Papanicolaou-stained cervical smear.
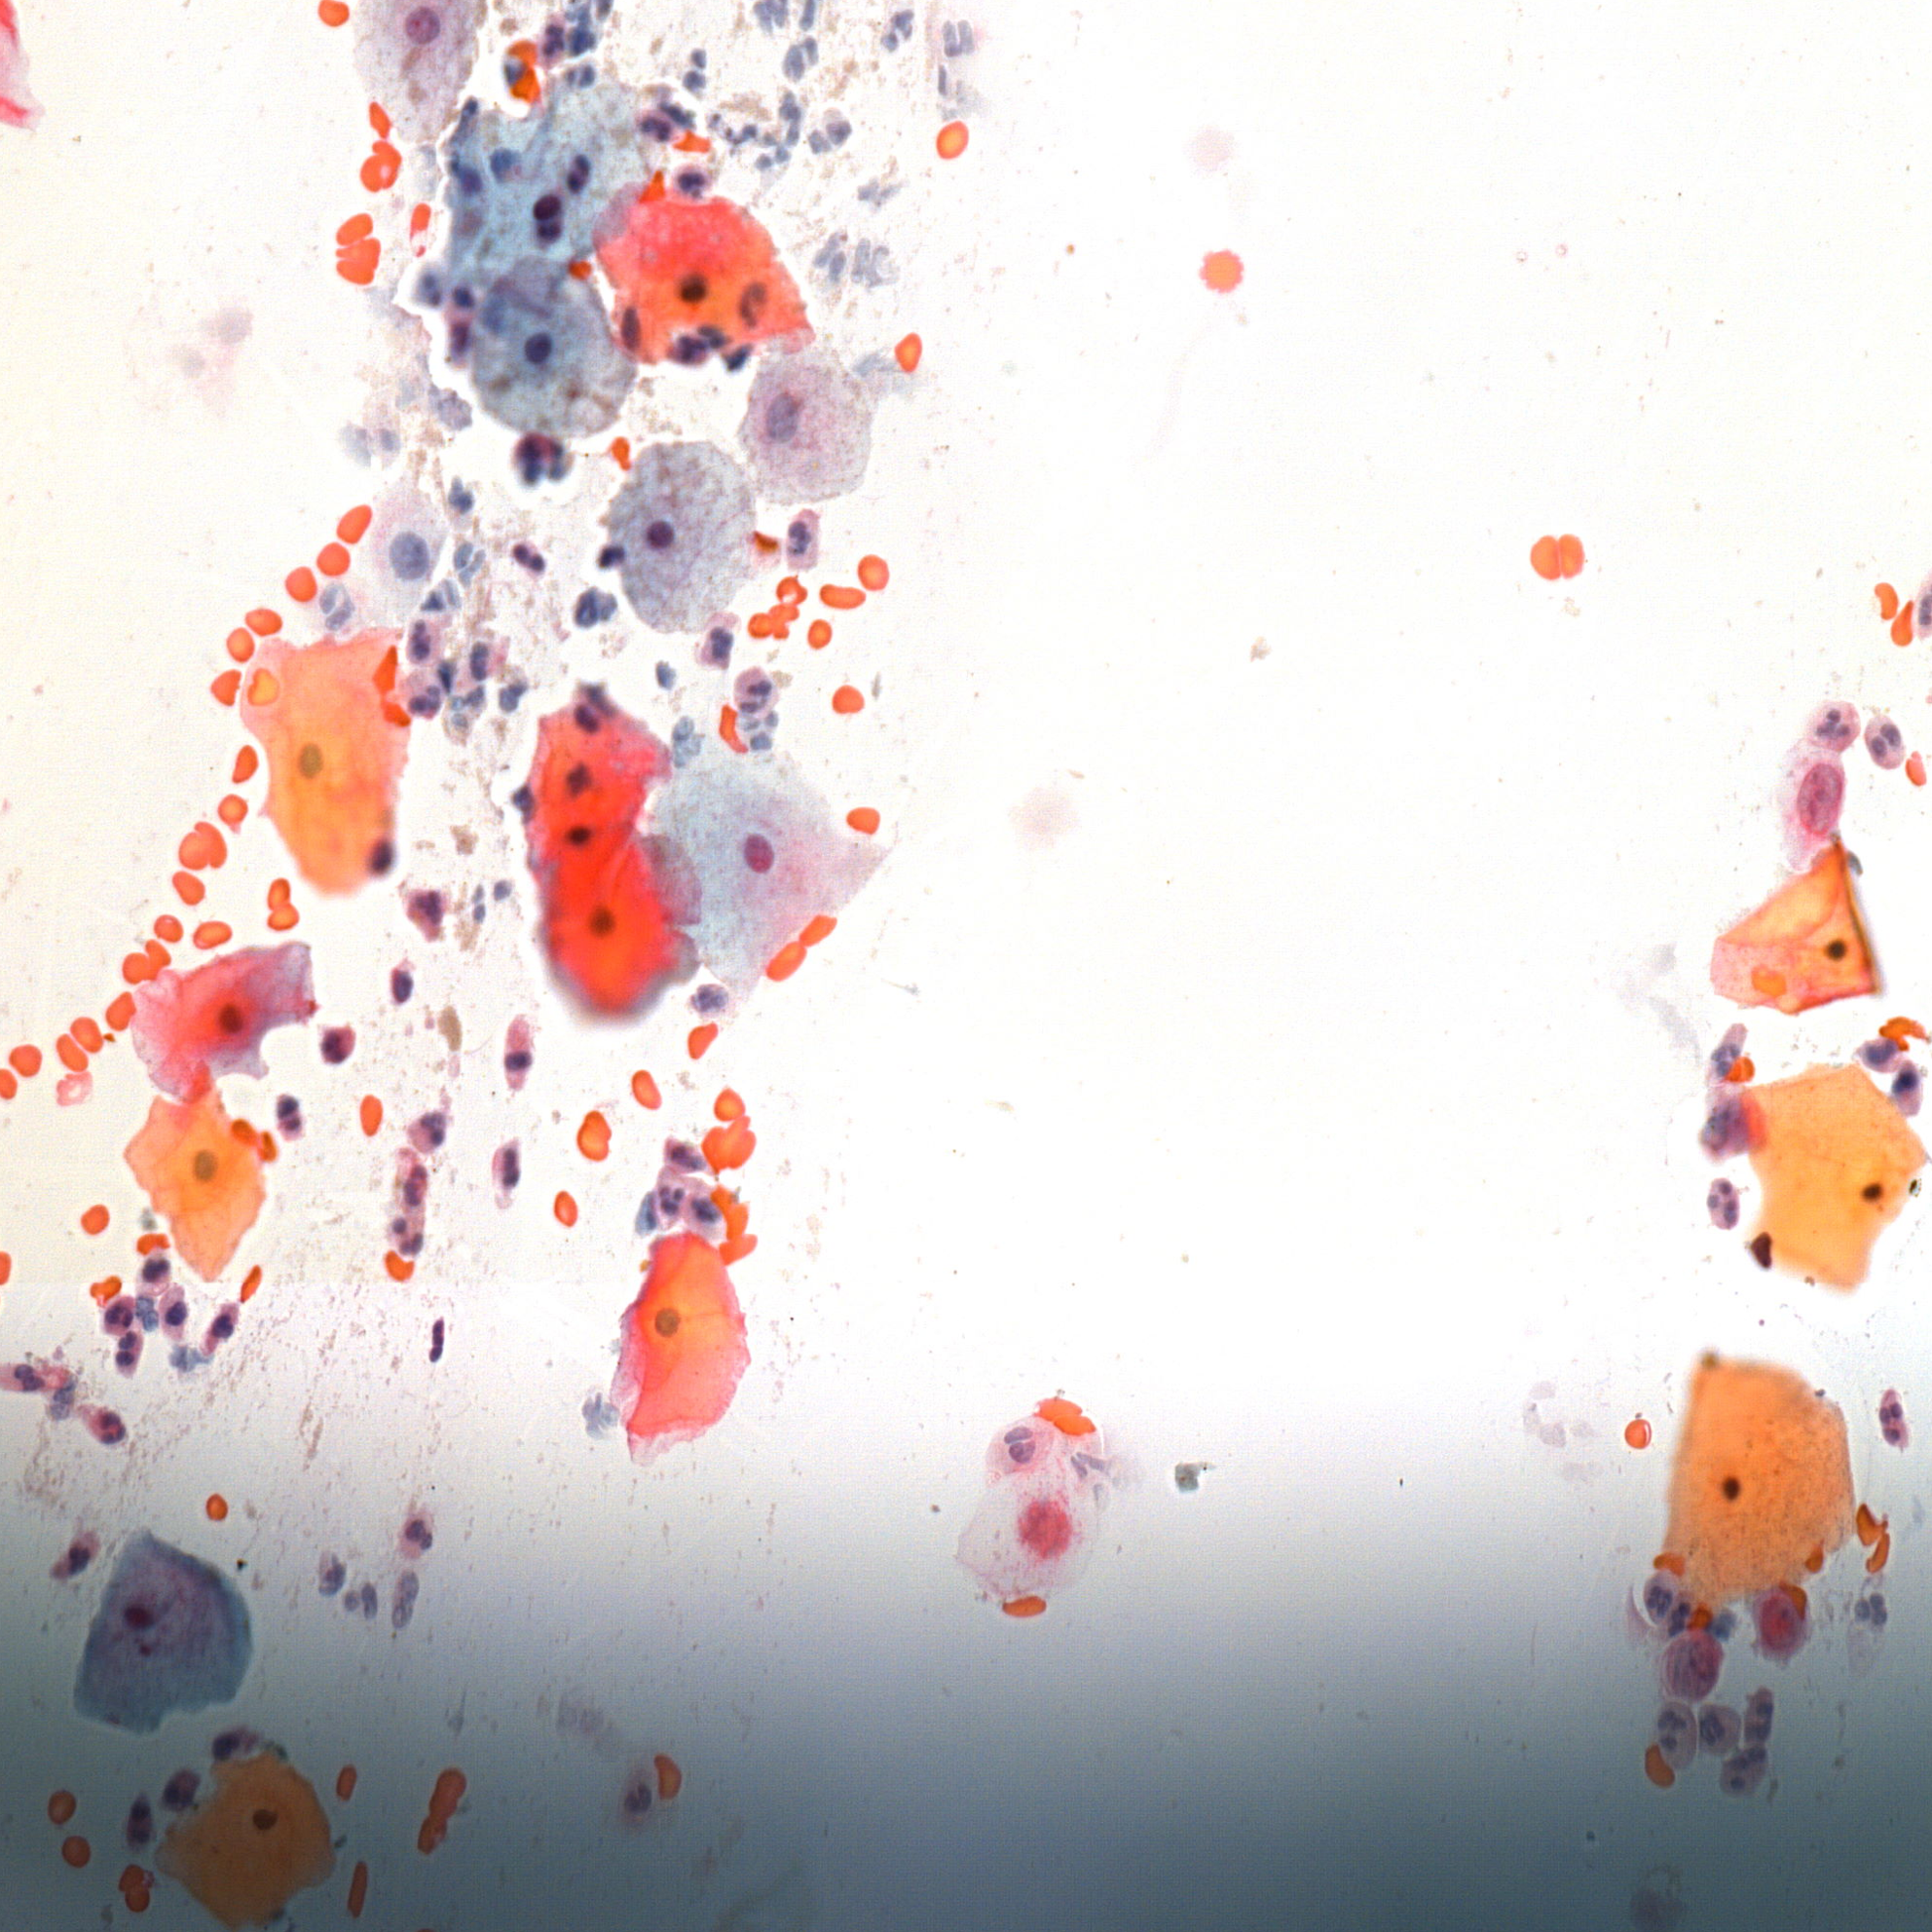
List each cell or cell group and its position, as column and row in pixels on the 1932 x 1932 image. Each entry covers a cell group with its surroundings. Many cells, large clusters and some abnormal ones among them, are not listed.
1. Normal cells (NILM): column 329, row 761
2. Normal cells (NILM): column 795, row 863
3. Normal cells (NILM): column 607, row 870
4. Normal cells (NILM): column 1793, row 1182
5. Normal cells (NILM): column 687, row 1310
6. Normal cells (NILM): column 1755, row 1483
7. Normal cells (NILM): column 169, row 1625
8. Normal cells (NILM): column 300, row 1845